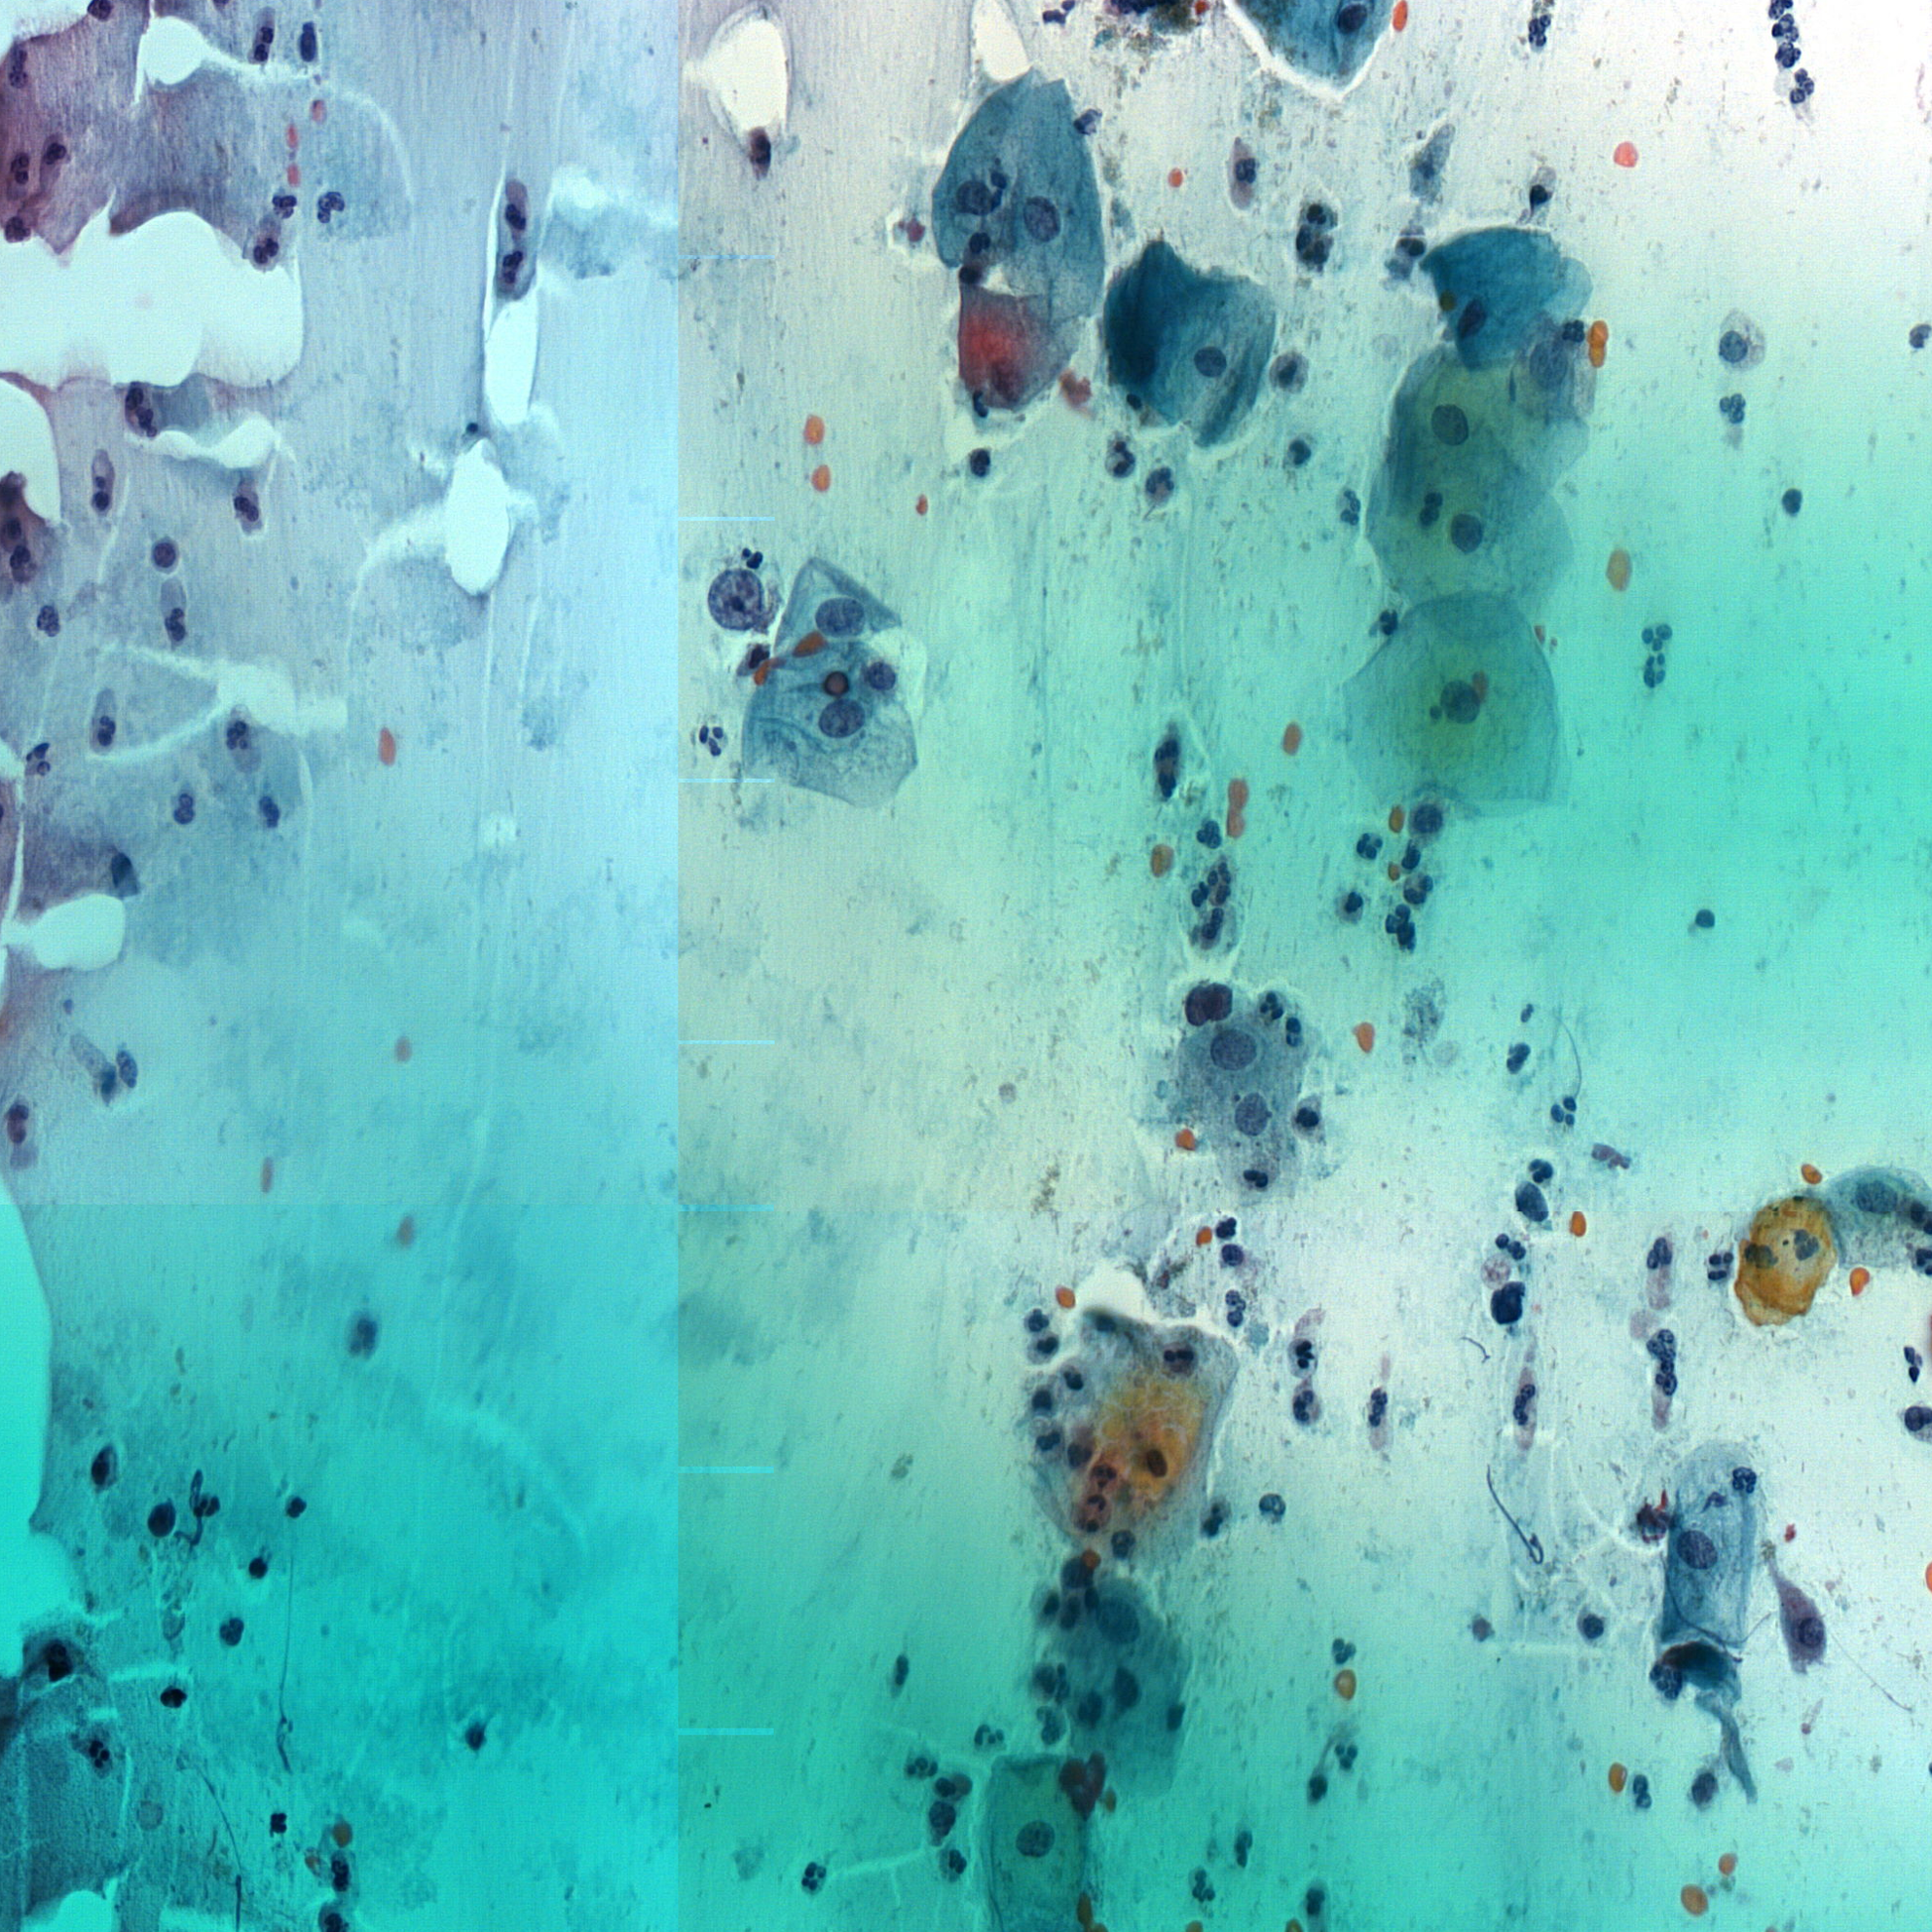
Digitized Pap smear, conventional preparation.
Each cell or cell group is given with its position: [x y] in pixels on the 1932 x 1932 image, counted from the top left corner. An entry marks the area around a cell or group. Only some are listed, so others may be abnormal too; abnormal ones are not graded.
Abnormal cells (epithelial cell abnormality): [1883 1210]
Negative for intraepithelial lesion or malignancy (NILM): [1016 189]; [1190 350]; [1222 1081]; [1713 1565]